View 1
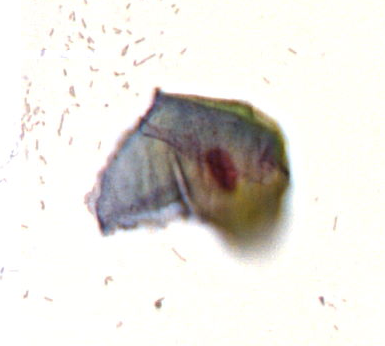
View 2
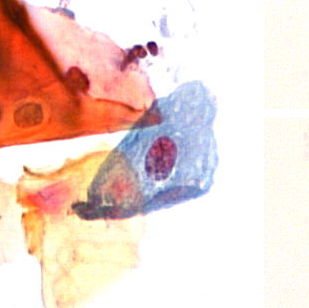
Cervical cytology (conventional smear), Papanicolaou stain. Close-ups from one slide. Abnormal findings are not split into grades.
View 1: normal cells (NILM)
View 2: normal cells (NILM)